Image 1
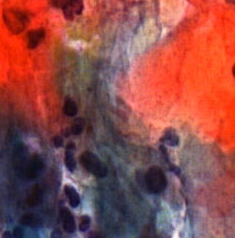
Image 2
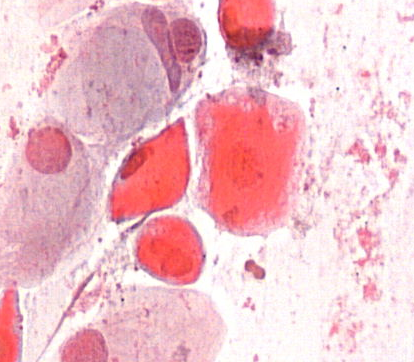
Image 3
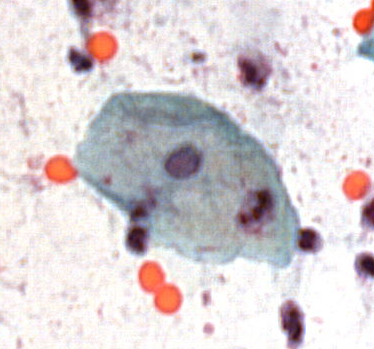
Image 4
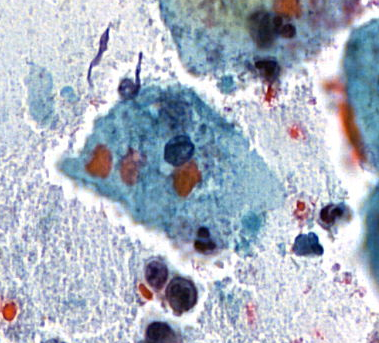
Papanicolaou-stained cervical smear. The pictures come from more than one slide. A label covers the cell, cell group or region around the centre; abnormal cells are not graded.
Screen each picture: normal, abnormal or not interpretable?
Image 1: not interpretable
Image 2: abnormal epithelial cells
Image 3: normal cells (NILM)
Image 4: normal cells (NILM)